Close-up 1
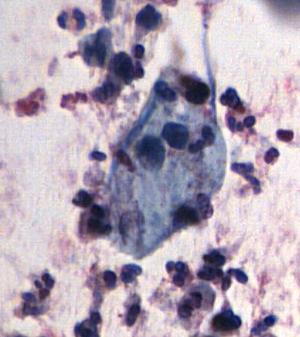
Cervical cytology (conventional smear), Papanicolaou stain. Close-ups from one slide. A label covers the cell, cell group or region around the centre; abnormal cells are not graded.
Seen here: negative for intraepithelial lesion or malignancy (NILM).
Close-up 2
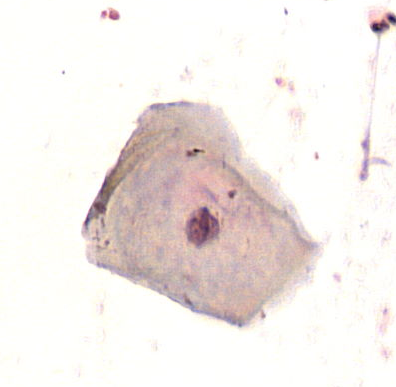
Negative for intraepithelial lesion or malignancy (NILM).
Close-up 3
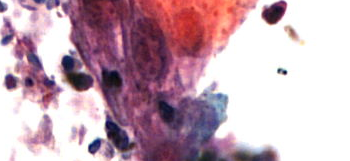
Seen here: abnormal cells (epithelial cell abnormality).
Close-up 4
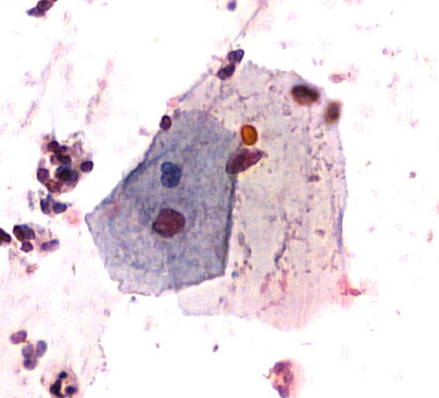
Negative for intraepithelial lesion or malignancy (NILM).
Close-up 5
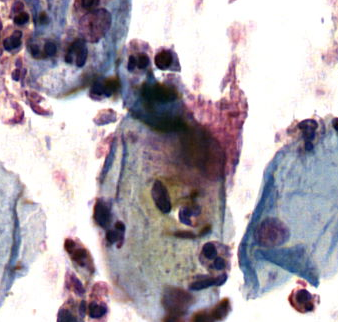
Negative for intraepithelial lesion or malignancy (NILM).
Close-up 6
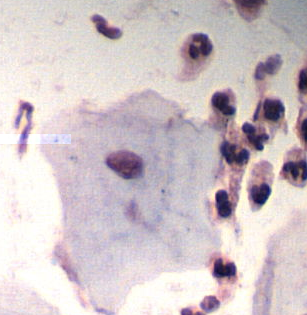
Interpretation: negative for intraepithelial lesion or malignancy (NILM).